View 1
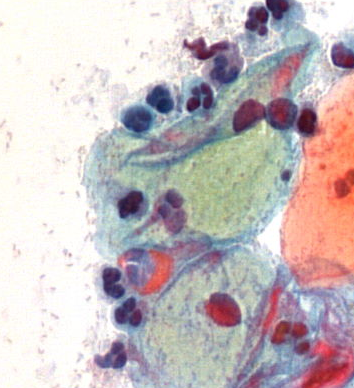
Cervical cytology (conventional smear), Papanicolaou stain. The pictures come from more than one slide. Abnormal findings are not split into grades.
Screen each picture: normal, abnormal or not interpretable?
Interpretation: no epithelial abnormality (NILM).
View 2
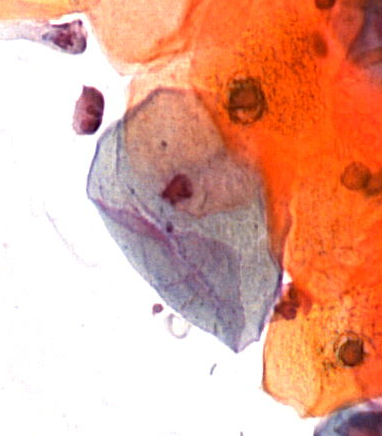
Seen here: no epithelial abnormality (NILM).
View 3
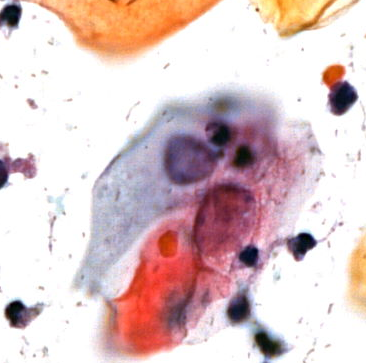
Classified as abnormal epithelial cells.
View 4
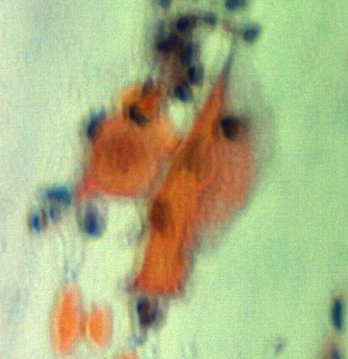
Seen here: unsuitable for assessment.
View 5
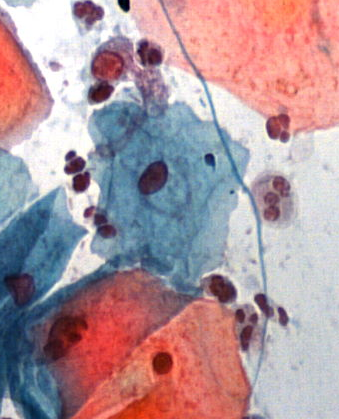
Seen here: no epithelial abnormality (NILM).
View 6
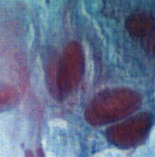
Read as abnormal epithelial cells.
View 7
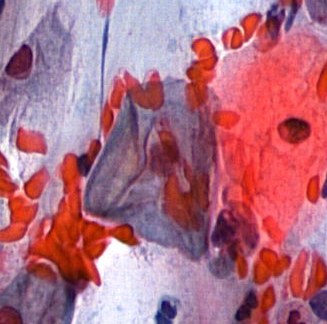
Read as no epithelial abnormality (NILM).
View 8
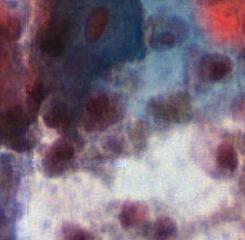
Unsuitable for assessment.